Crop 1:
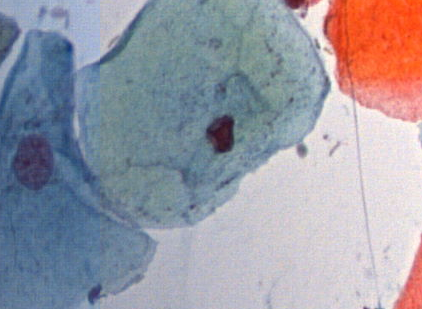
Cervical cytology (conventional smear), Papanicolaou stain.
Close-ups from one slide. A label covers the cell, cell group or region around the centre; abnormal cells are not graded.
Screening result: normal cells (NILM)
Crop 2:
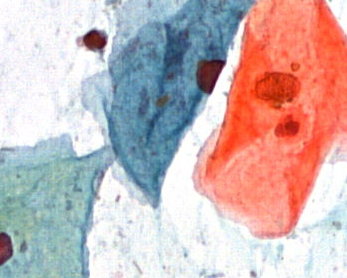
Screening result: normal cells (NILM)
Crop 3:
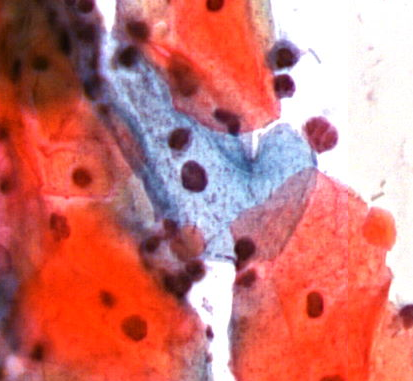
Screening result: normal cells (NILM)
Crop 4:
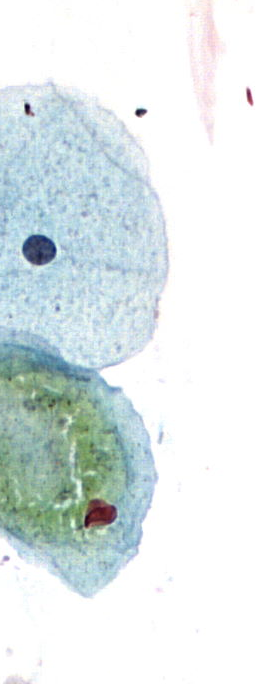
Screening result: normal cells (NILM)
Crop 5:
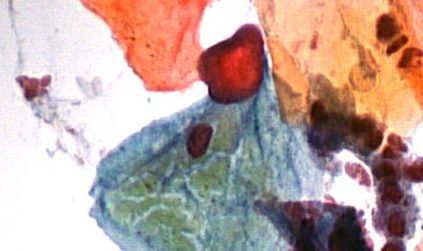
Screening result: normal cells (NILM)